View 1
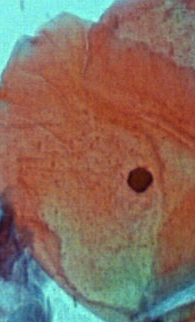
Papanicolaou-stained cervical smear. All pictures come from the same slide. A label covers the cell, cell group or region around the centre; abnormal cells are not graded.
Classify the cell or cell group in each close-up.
Seen here: not interpretable.
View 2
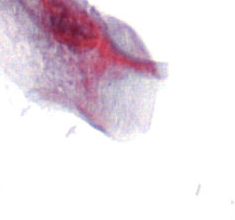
Not interpretable.
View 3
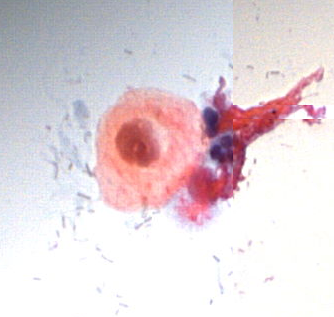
Normal cells (NILM).
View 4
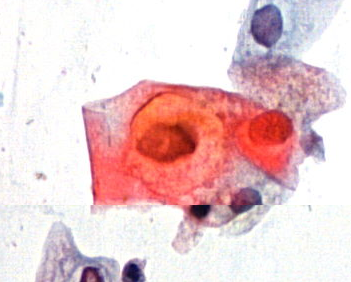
Interpretation: abnormal epithelial cells.